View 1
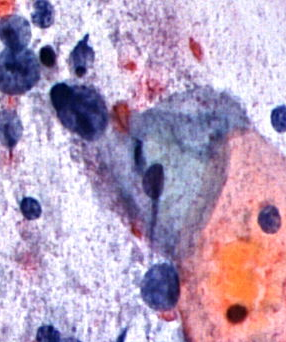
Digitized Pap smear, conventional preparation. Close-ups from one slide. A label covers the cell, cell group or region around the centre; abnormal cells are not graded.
{"screening_result": "abnormal cells (epithelial cell abnormality)"}
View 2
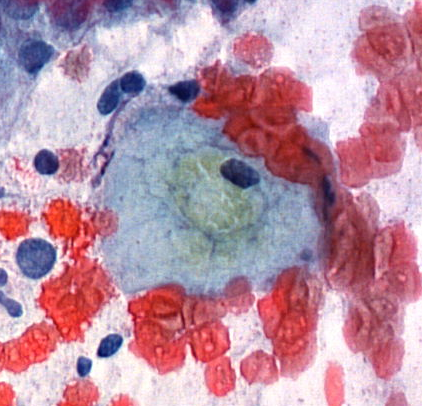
{"screening_result": "normal cells (NILM)"}
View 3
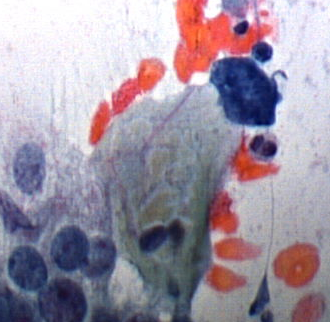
{"screening_result": "not interpretable"}
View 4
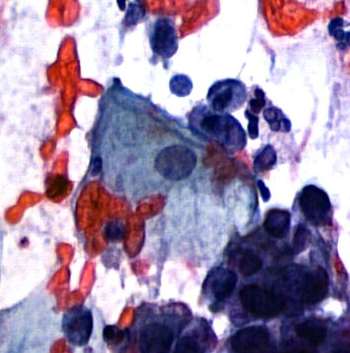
{"screening_result": "abnormal cells (epithelial cell abnormality)"}
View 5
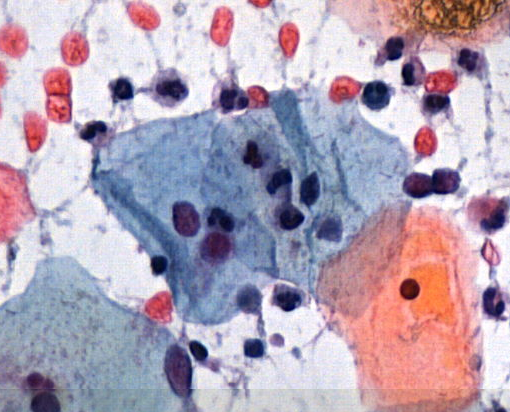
{"screening_result": "normal cells (NILM)"}